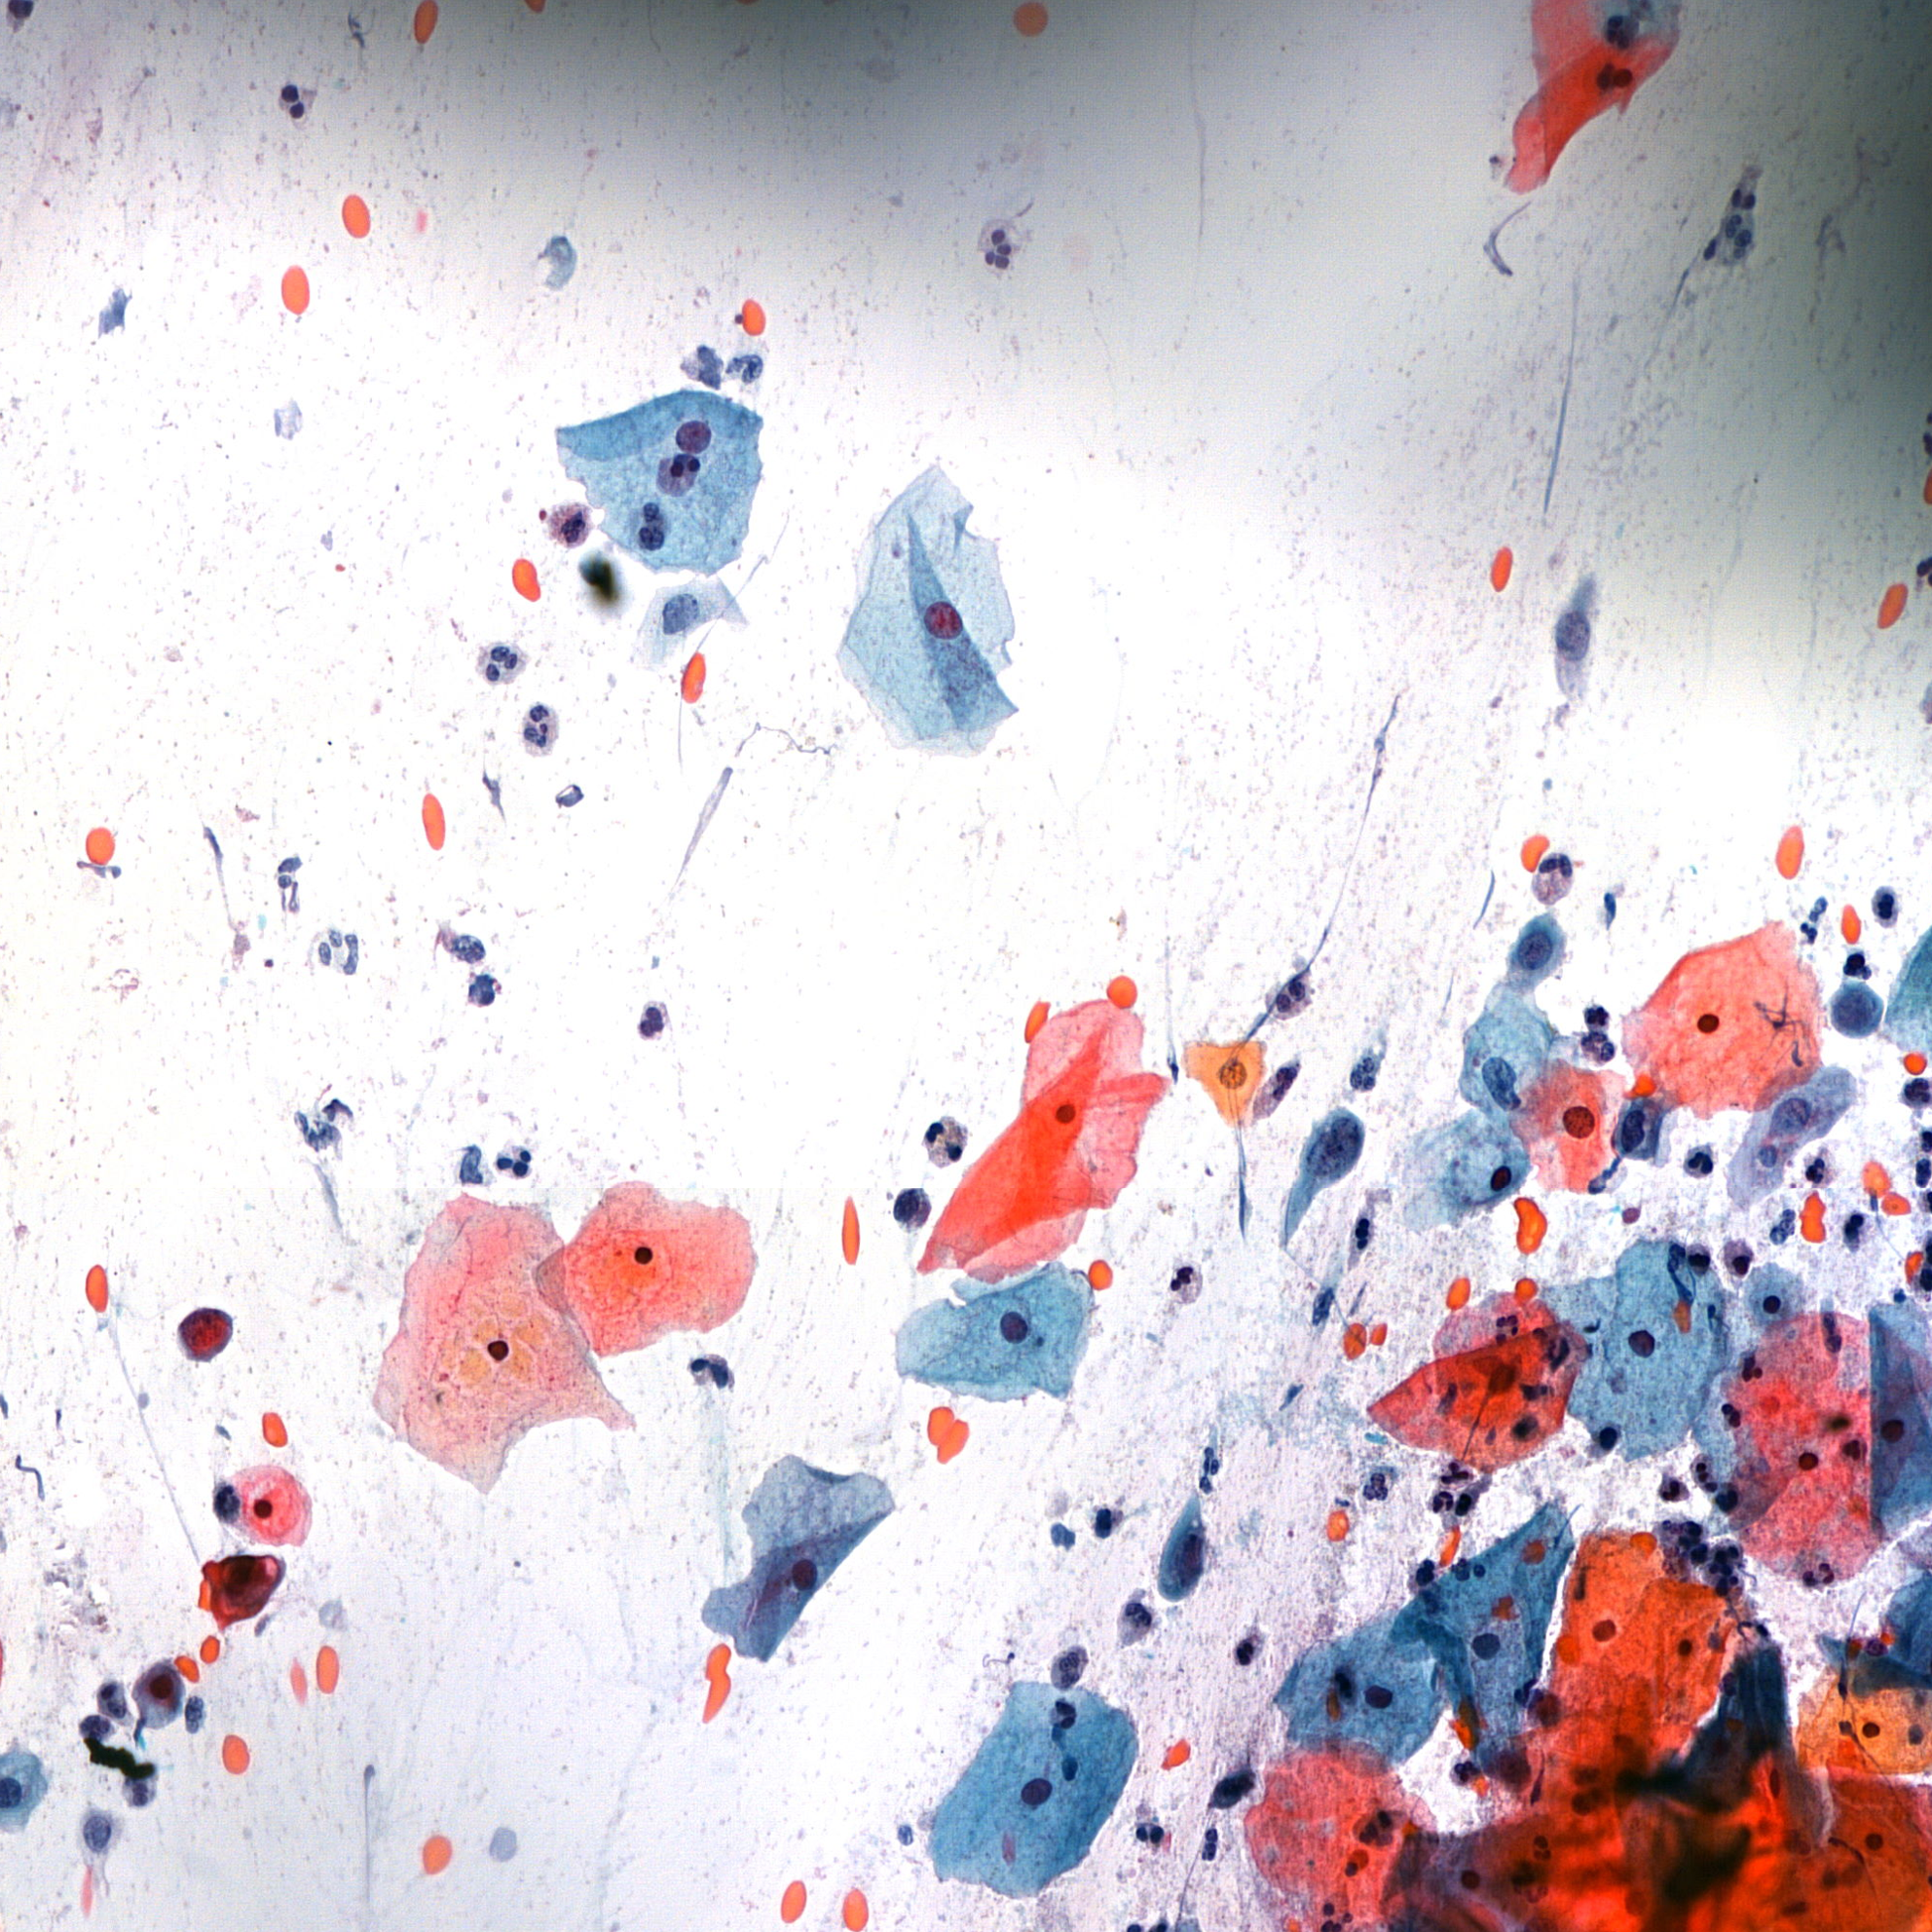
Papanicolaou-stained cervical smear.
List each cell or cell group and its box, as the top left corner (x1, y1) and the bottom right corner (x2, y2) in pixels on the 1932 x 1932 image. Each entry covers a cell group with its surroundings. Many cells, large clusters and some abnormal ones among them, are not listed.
- x1=1324, y1=898, x2=1675, y2=1304: abnormal epithelial cells
- x1=805, y1=1169, x2=1186, y2=1490: normal cells (NILM)